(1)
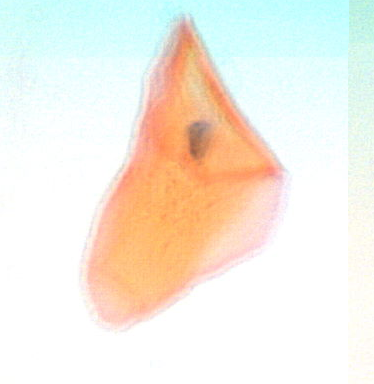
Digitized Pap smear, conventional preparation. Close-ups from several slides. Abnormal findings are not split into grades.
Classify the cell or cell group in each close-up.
Seen here: normal, NILM.
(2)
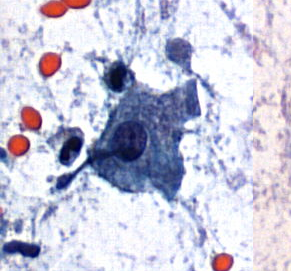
Classified as abnormal epithelial cells.
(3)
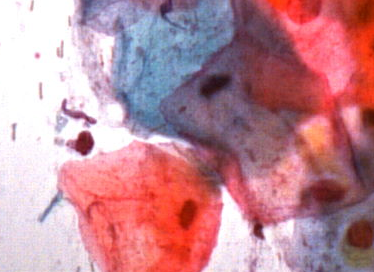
Classified as normal, NILM.
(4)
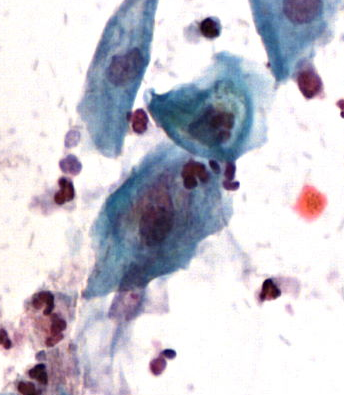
Classified as normal, NILM.
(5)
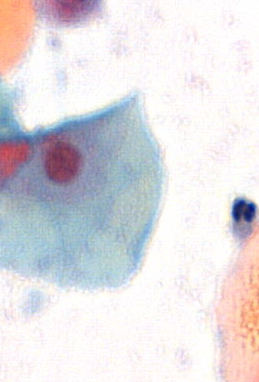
Interpretation: not interpretable.
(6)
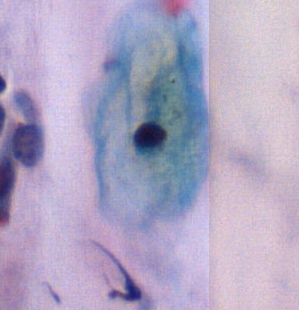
Normal, NILM.
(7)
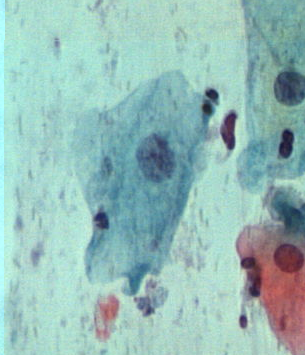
Read as normal, NILM.
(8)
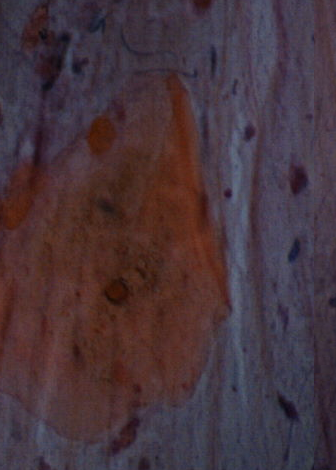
Read as normal, NILM.